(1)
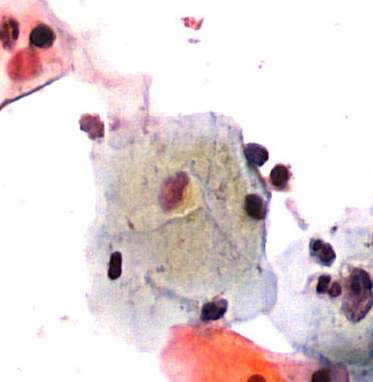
Cervical cytology (conventional smear), Papanicolaou stain.
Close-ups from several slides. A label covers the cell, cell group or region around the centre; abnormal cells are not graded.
{"screening_result": "normal cells (NILM)"}
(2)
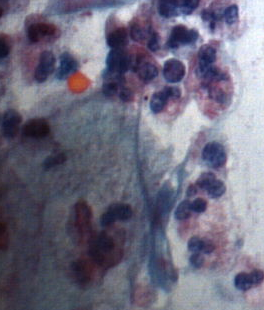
{"screening_result": "not interpretable"}
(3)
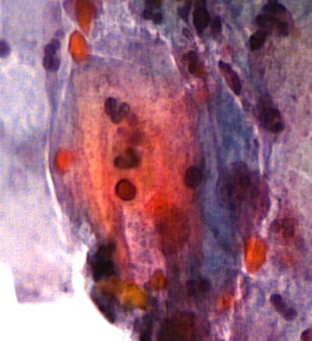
{"screening_result": "normal cells (NILM)"}
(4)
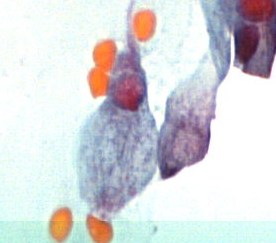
{"screening_result": "normal cells (NILM)"}
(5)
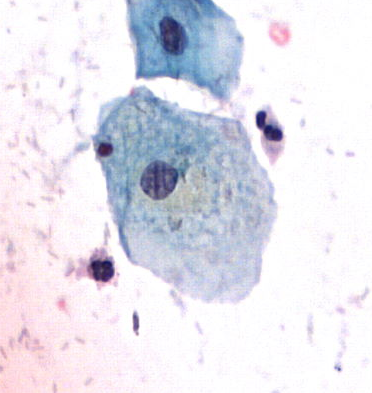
{"screening_result": "normal cells (NILM)"}
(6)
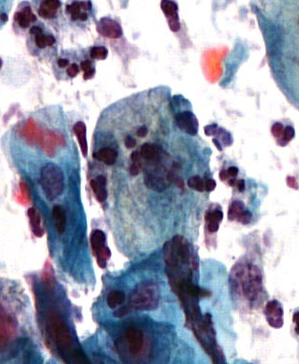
{"screening_result": "abnormal cells (epithelial cell abnormality)"}